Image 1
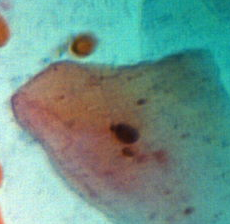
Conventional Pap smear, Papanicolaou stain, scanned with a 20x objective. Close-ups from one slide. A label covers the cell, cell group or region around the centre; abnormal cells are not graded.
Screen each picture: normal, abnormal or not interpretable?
Classified as normal cells (NILM).
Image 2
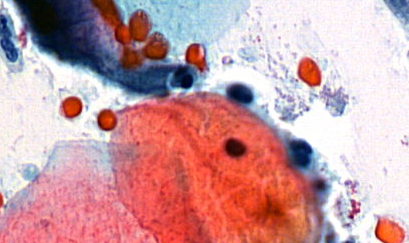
Interpretation: normal cells (NILM).
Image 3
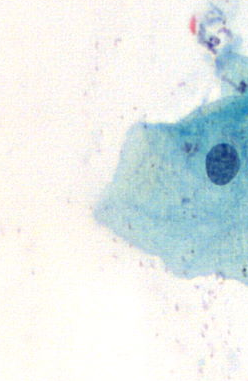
Seen here: normal cells (NILM).
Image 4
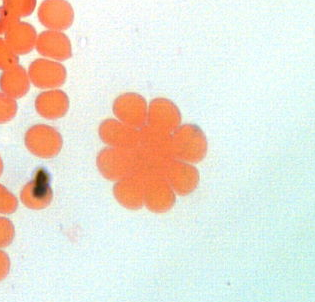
Read as not suitable for evaluation.
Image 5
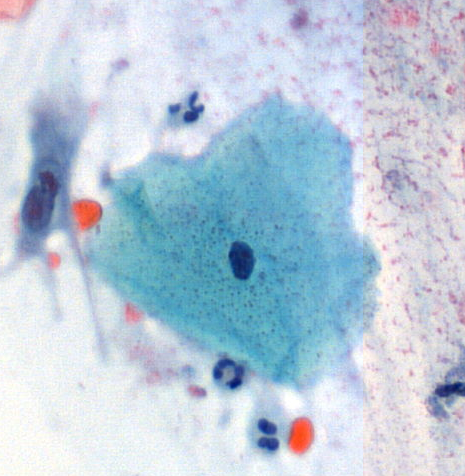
Seen here: normal cells (NILM).
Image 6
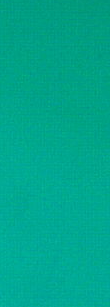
Seen here: not suitable for evaluation.